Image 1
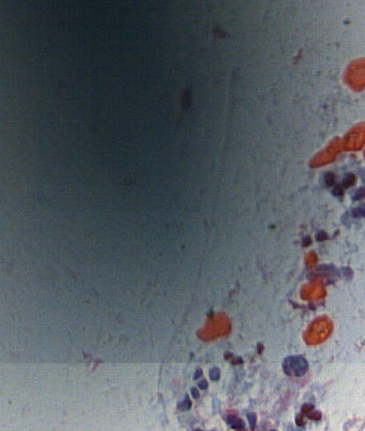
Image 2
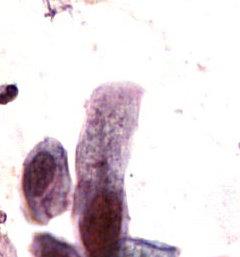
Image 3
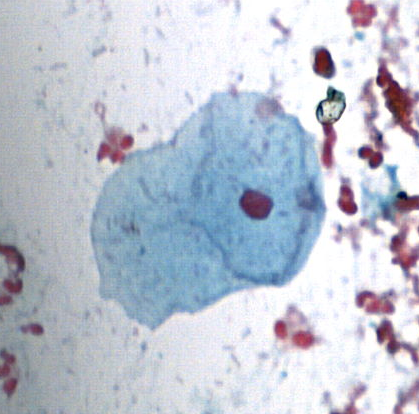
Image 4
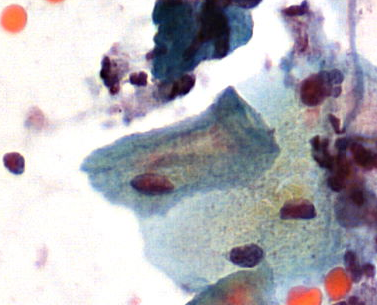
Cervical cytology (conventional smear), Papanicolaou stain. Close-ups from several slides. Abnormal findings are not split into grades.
Image 1: unsuitable for assessment
Image 2: abnormal epithelial cells
Image 3: negative for intraepithelial lesion or malignancy (NILM)
Image 4: negative for intraepithelial lesion or malignancy (NILM)